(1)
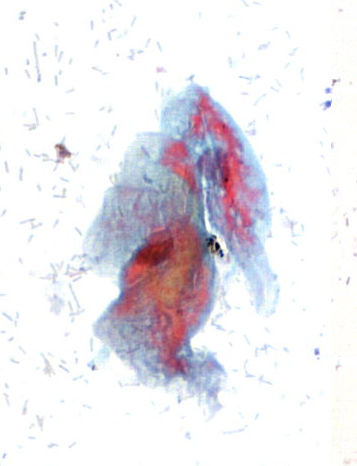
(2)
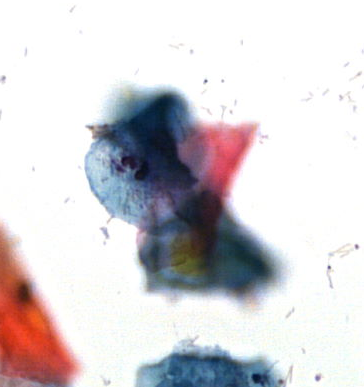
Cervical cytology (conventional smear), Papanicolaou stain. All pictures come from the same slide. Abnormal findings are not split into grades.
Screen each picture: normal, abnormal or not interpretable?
Image 1: not suitable for evaluation
Image 2: not suitable for evaluation